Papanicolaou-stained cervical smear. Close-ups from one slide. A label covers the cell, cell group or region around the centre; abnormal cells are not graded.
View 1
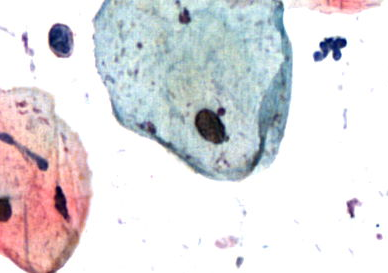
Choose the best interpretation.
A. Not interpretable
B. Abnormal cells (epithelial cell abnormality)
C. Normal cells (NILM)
C. Normal cells (NILM)
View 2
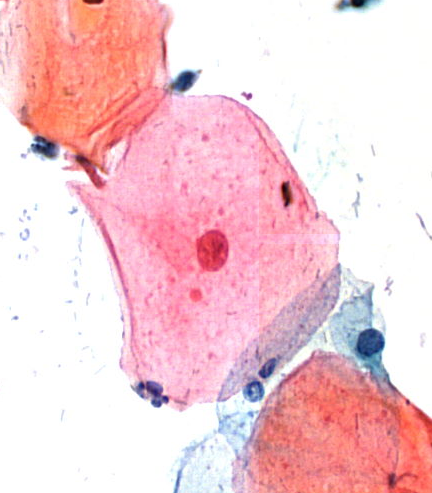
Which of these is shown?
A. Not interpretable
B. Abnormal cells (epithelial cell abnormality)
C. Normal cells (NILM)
C. Normal cells (NILM)
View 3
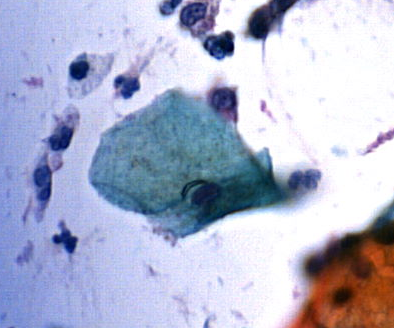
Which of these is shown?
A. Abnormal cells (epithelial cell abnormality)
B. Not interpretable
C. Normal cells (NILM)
C. Normal cells (NILM)